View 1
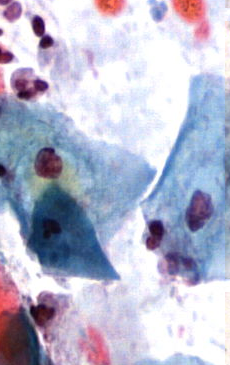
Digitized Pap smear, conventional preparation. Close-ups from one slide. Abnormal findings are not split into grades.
Screening result: normal, NILM
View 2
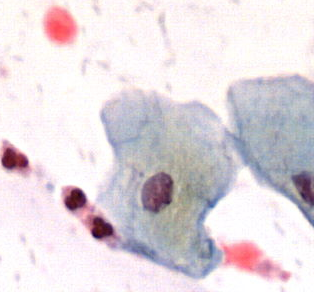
Screening result: normal, NILM
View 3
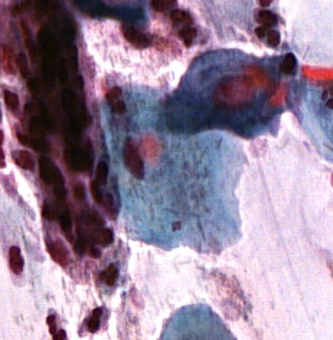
Screening result: normal, NILM
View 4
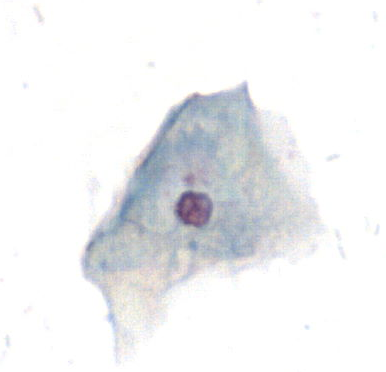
Screening result: normal, NILM